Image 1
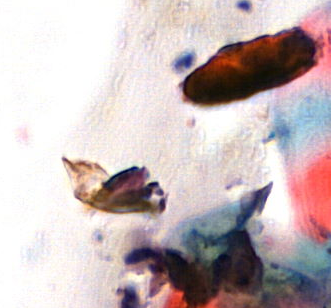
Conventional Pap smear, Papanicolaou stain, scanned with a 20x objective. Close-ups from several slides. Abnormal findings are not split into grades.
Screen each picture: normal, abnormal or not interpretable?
Unsuitable for assessment.
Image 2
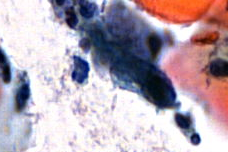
Classified as unsuitable for assessment.